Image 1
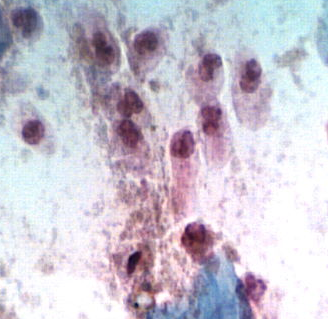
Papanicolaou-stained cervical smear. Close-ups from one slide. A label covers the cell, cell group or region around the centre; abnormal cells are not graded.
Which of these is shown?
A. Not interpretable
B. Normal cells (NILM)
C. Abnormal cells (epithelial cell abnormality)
A. Not interpretable
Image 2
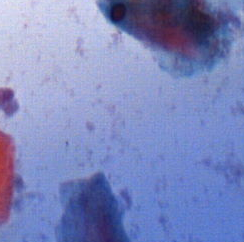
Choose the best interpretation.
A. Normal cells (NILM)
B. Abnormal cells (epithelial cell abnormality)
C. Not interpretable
C. Not interpretable
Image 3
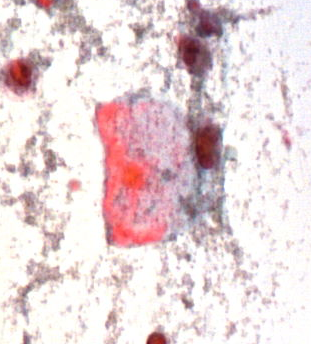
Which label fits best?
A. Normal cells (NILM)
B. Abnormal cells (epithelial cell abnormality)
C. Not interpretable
C. Not interpretable